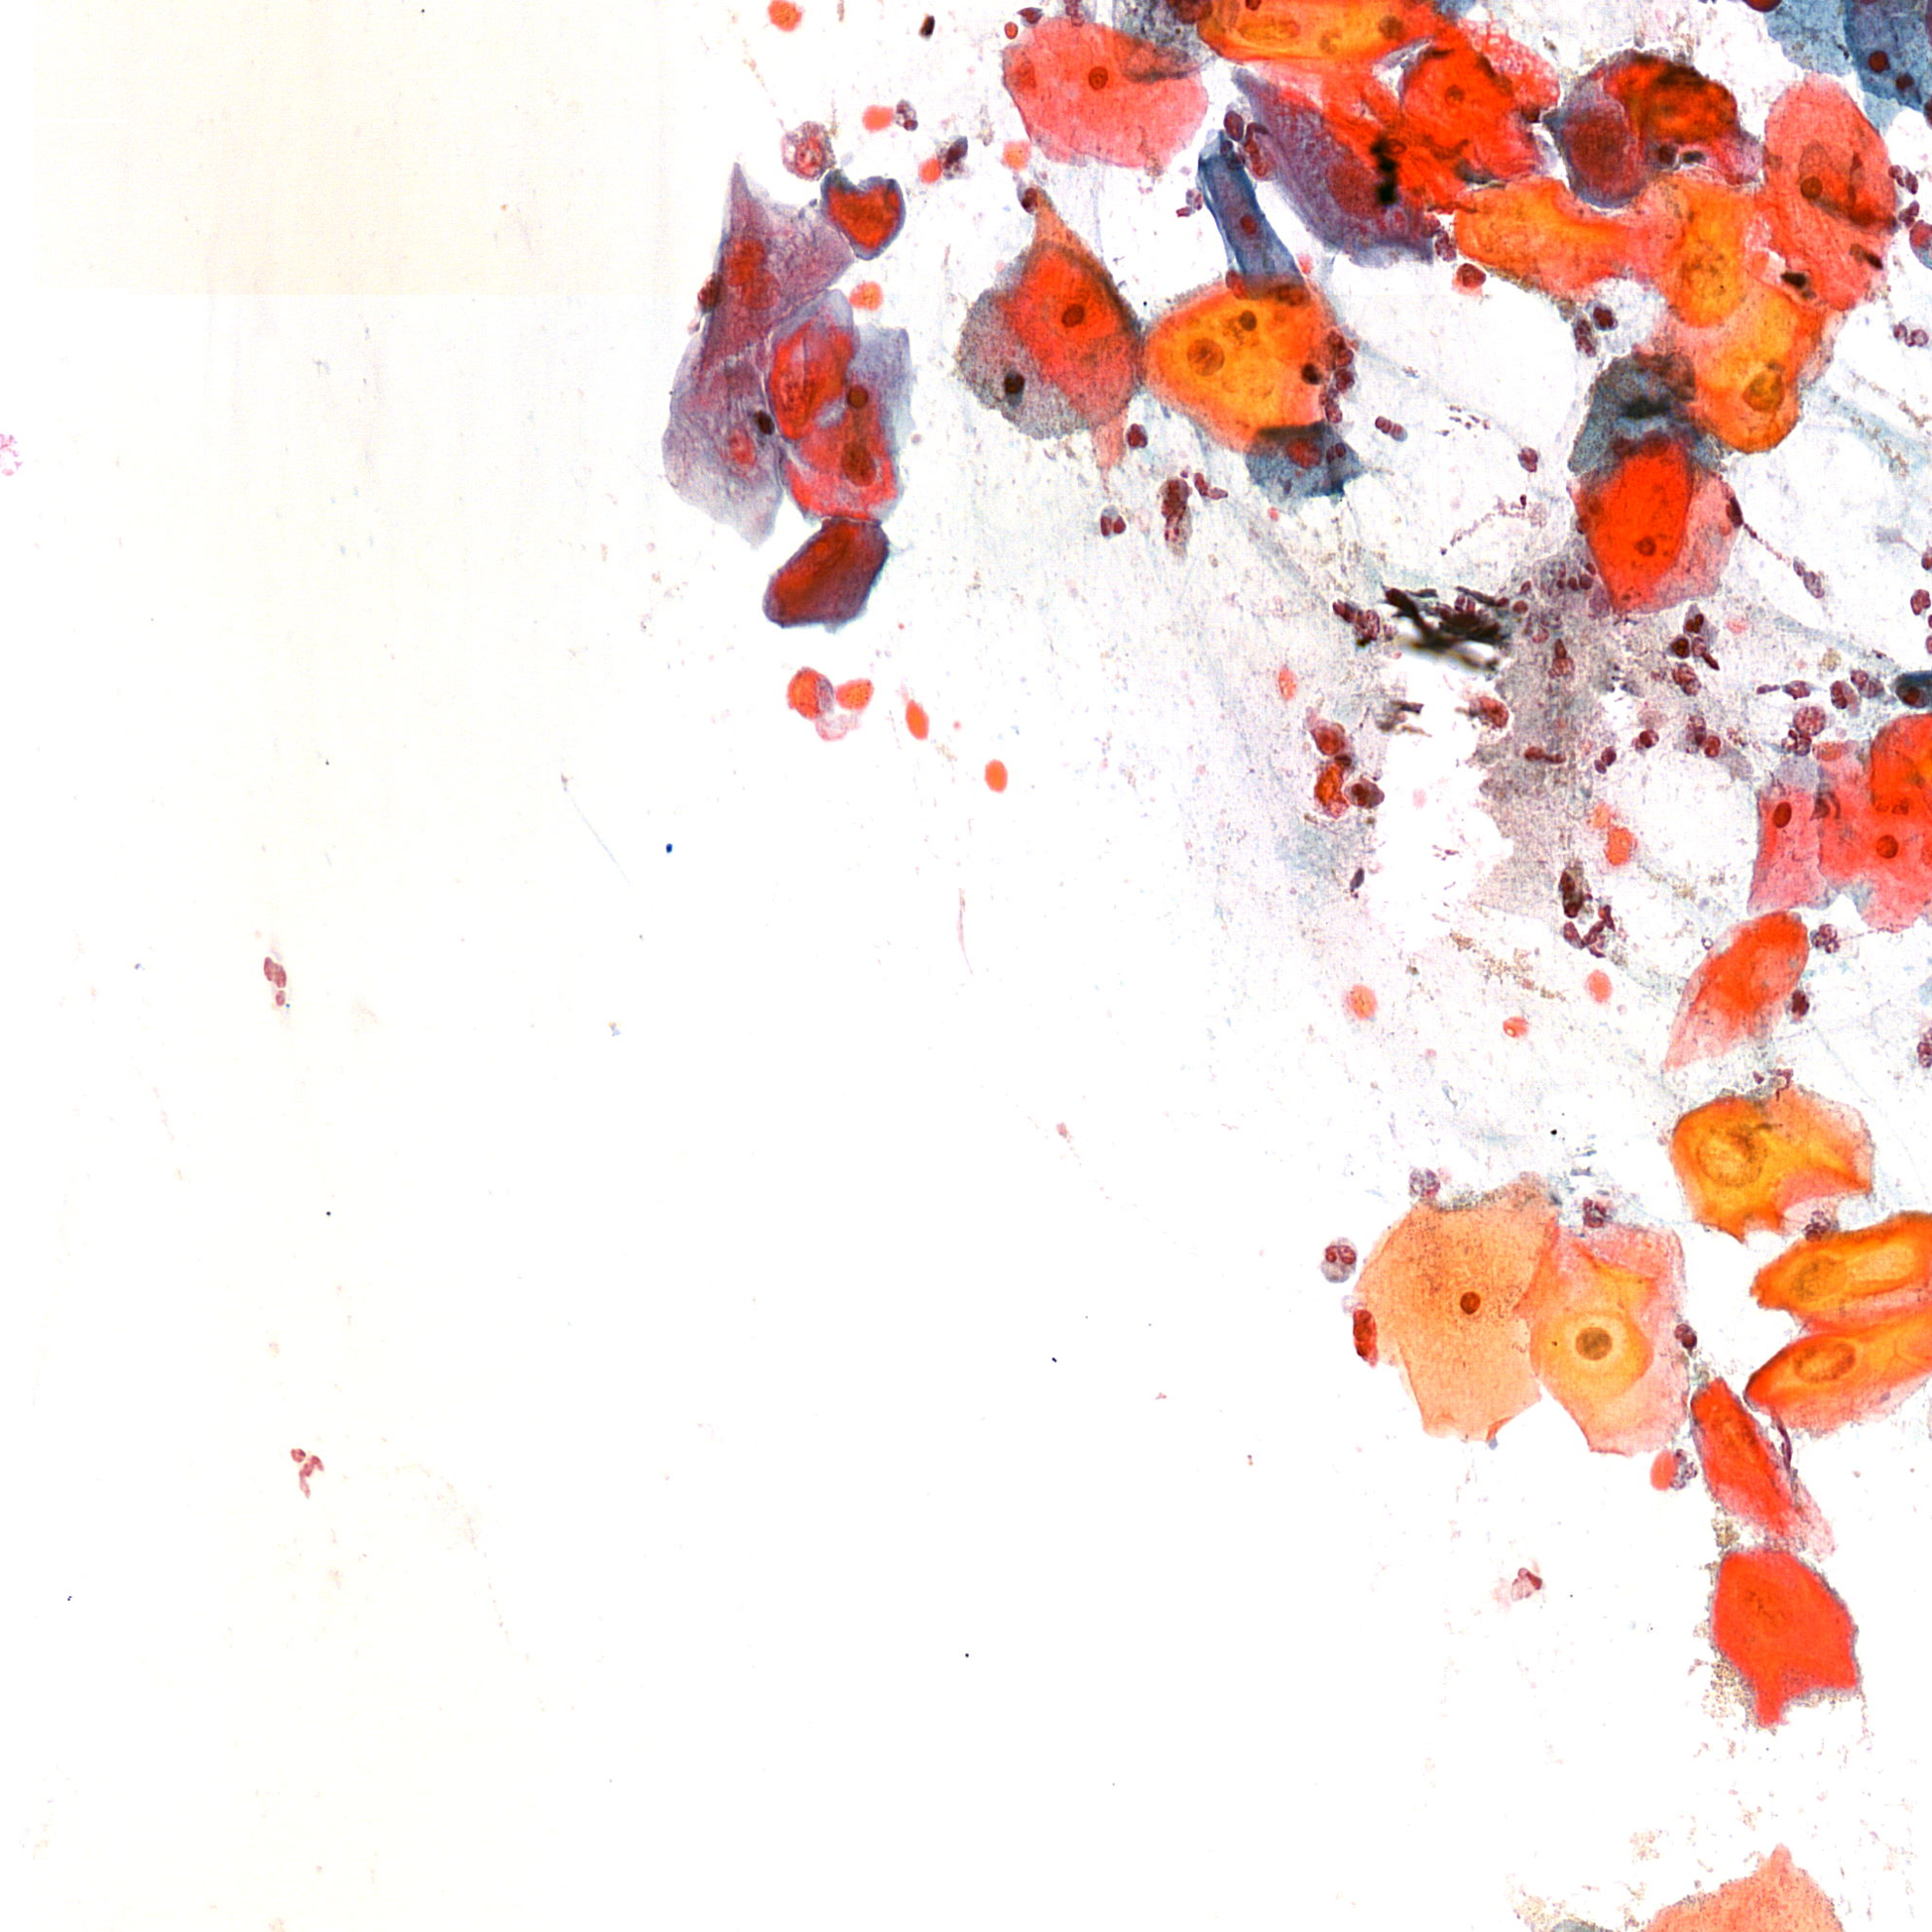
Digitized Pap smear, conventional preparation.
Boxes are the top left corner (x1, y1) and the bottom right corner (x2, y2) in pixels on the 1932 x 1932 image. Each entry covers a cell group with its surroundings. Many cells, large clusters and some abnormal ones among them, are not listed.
1. Epithelial cell abnormality: x1=612, y1=180, x2=995, y2=664
2. Epithelial cell abnormality: x1=1570, y1=1004, x2=1932, y2=1327
3. Epithelial cell abnormality: x1=1694, y1=1123, x2=1932, y2=1528